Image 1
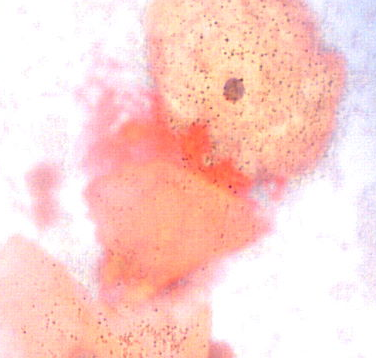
Conventional Pap smear, Papanicolaou stain, scanned with a 20x objective.
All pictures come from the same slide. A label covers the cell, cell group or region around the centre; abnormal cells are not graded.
Classified as not interpretable.
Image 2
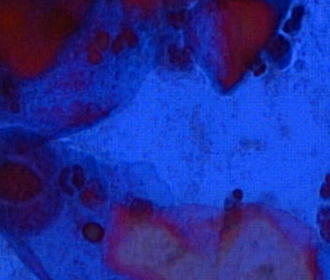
Classified as not interpretable.
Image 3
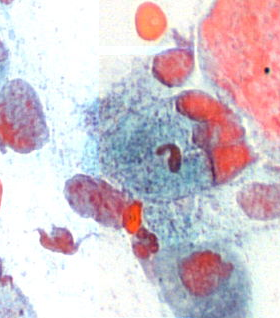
Classified as not interpretable.
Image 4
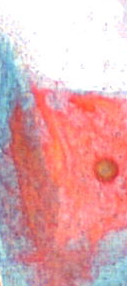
Classified as not interpretable.
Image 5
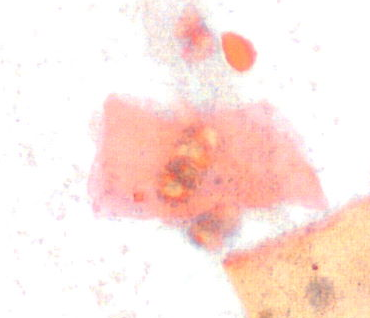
Seen here: not interpretable.